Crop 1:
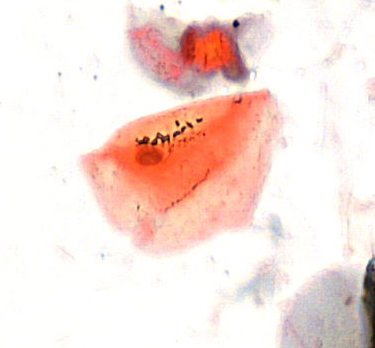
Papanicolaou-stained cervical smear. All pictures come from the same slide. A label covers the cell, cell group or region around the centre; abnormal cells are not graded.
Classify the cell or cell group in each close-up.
Interpretation: not suitable for evaluation.
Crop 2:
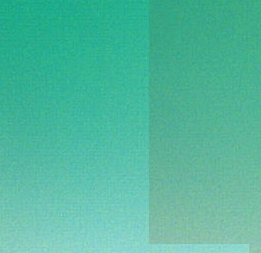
Not suitable for evaluation.
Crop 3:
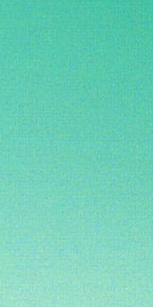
Not suitable for evaluation.